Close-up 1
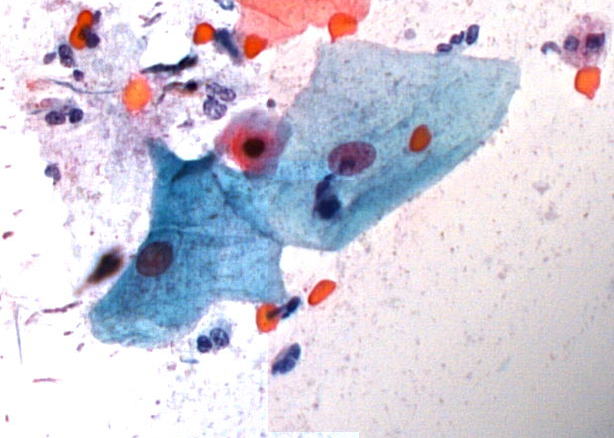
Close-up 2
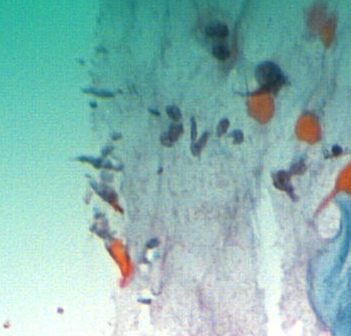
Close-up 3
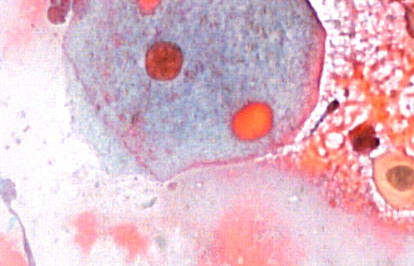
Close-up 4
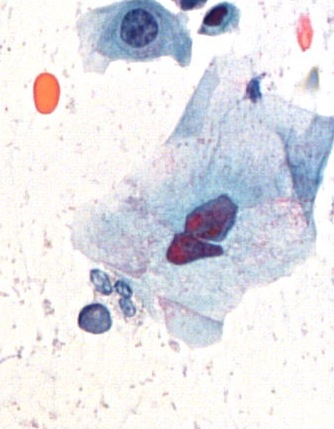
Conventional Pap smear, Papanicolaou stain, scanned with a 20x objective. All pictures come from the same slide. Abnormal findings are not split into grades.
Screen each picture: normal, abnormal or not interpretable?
Close-up 1: normal cells (NILM)
Close-up 2: not suitable for evaluation
Close-up 3: normal cells (NILM)
Close-up 4: abnormal cells (epithelial cell abnormality)